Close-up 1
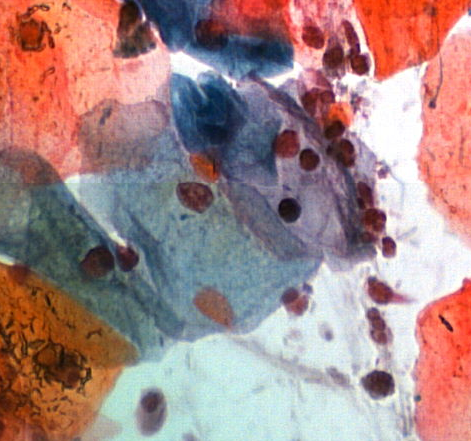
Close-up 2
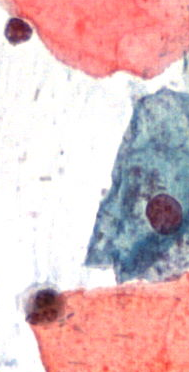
Digitized Pap smear, conventional preparation.
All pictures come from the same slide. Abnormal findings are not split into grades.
Close-up 1: normal cells (NILM)
Close-up 2: normal cells (NILM)